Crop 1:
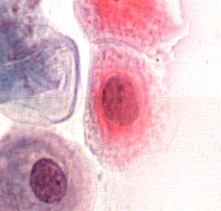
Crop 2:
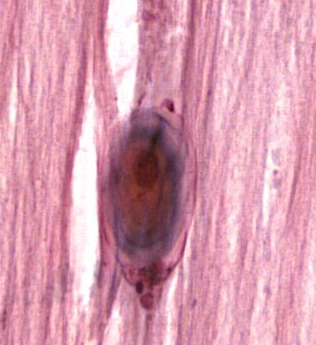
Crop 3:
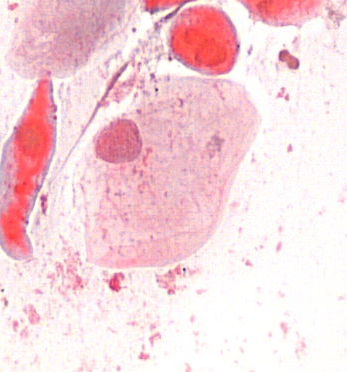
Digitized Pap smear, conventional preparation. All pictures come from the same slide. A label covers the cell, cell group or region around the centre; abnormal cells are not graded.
{"crop_1": "abnormal cells (epithelial cell abnormality)", "crop_2": "normal cells (NILM)", "crop_3": "abnormal cells (epithelial cell abnormality)"}